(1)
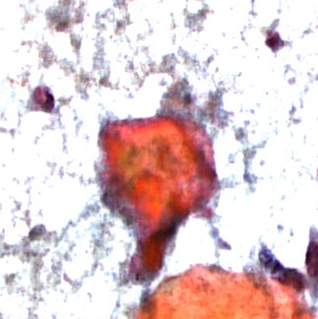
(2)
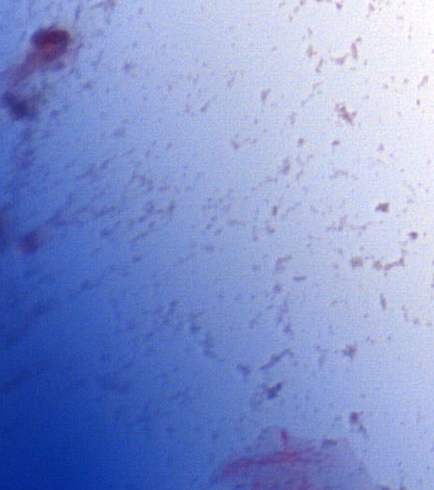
Papanicolaou-stained cervical smear.
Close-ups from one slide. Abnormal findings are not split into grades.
Image 1: not suitable for evaluation
Image 2: not suitable for evaluation